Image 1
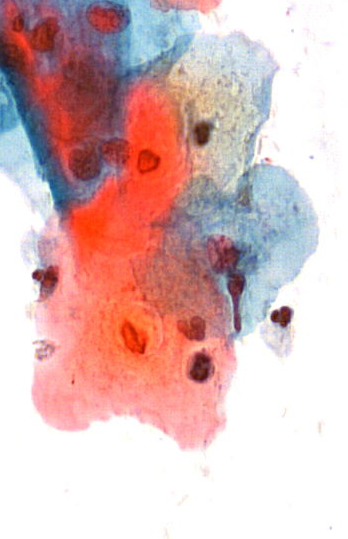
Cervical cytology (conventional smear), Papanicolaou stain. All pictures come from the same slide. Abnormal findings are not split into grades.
{"screening_result": "normal cells (NILM)"}
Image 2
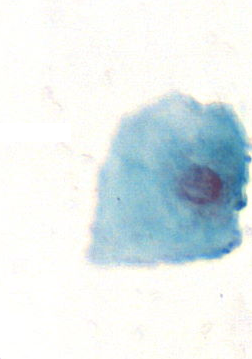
{"screening_result": "normal cells (NILM)"}
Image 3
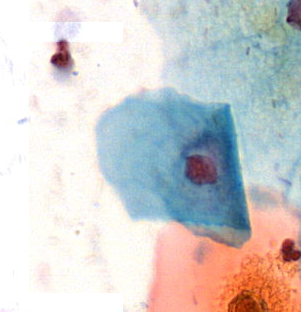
{"screening_result": "normal cells (NILM)"}
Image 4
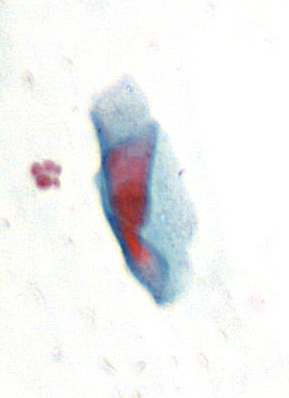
{"screening_result": "normal cells (NILM)"}
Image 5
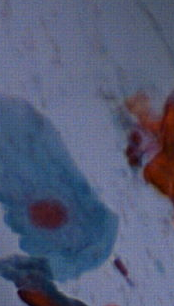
{"screening_result": "normal cells (NILM)"}
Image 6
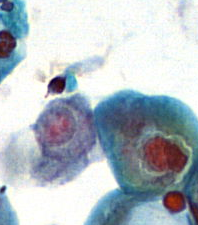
{"screening_result": "normal cells (NILM)"}